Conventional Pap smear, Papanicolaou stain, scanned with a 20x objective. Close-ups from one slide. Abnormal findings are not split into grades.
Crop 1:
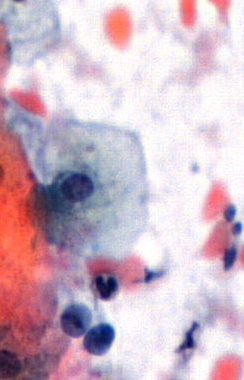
Screening result: no epithelial abnormality (NILM)
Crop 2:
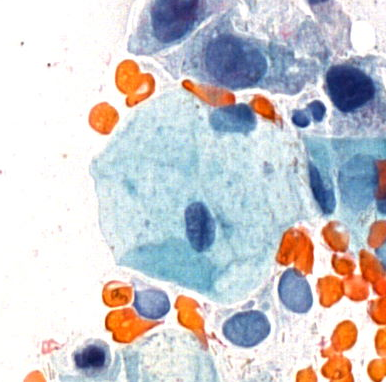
Screening result: no epithelial abnormality (NILM)
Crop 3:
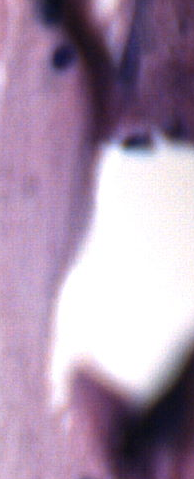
Screening result: not interpretable
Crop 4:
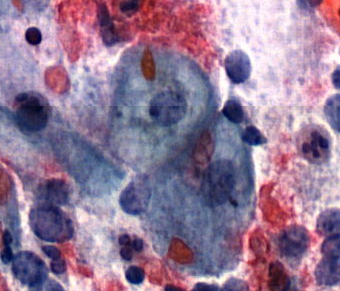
Screening result: no epithelial abnormality (NILM)